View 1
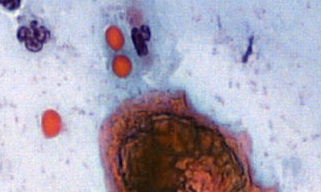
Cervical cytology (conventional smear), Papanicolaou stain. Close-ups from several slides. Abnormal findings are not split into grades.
Read as not interpretable.
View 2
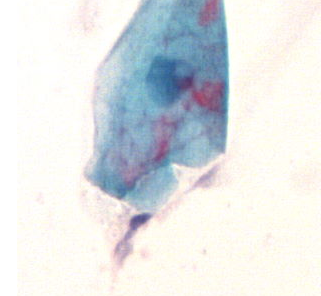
Seen here: normal cells (NILM).
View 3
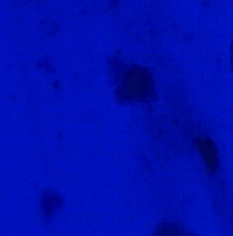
Seen here: not interpretable.
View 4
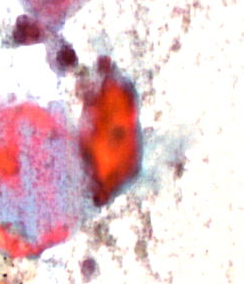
Read as not interpretable.
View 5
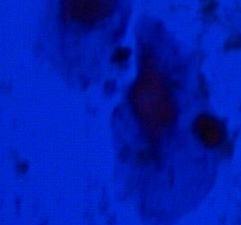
Seen here: not interpretable.